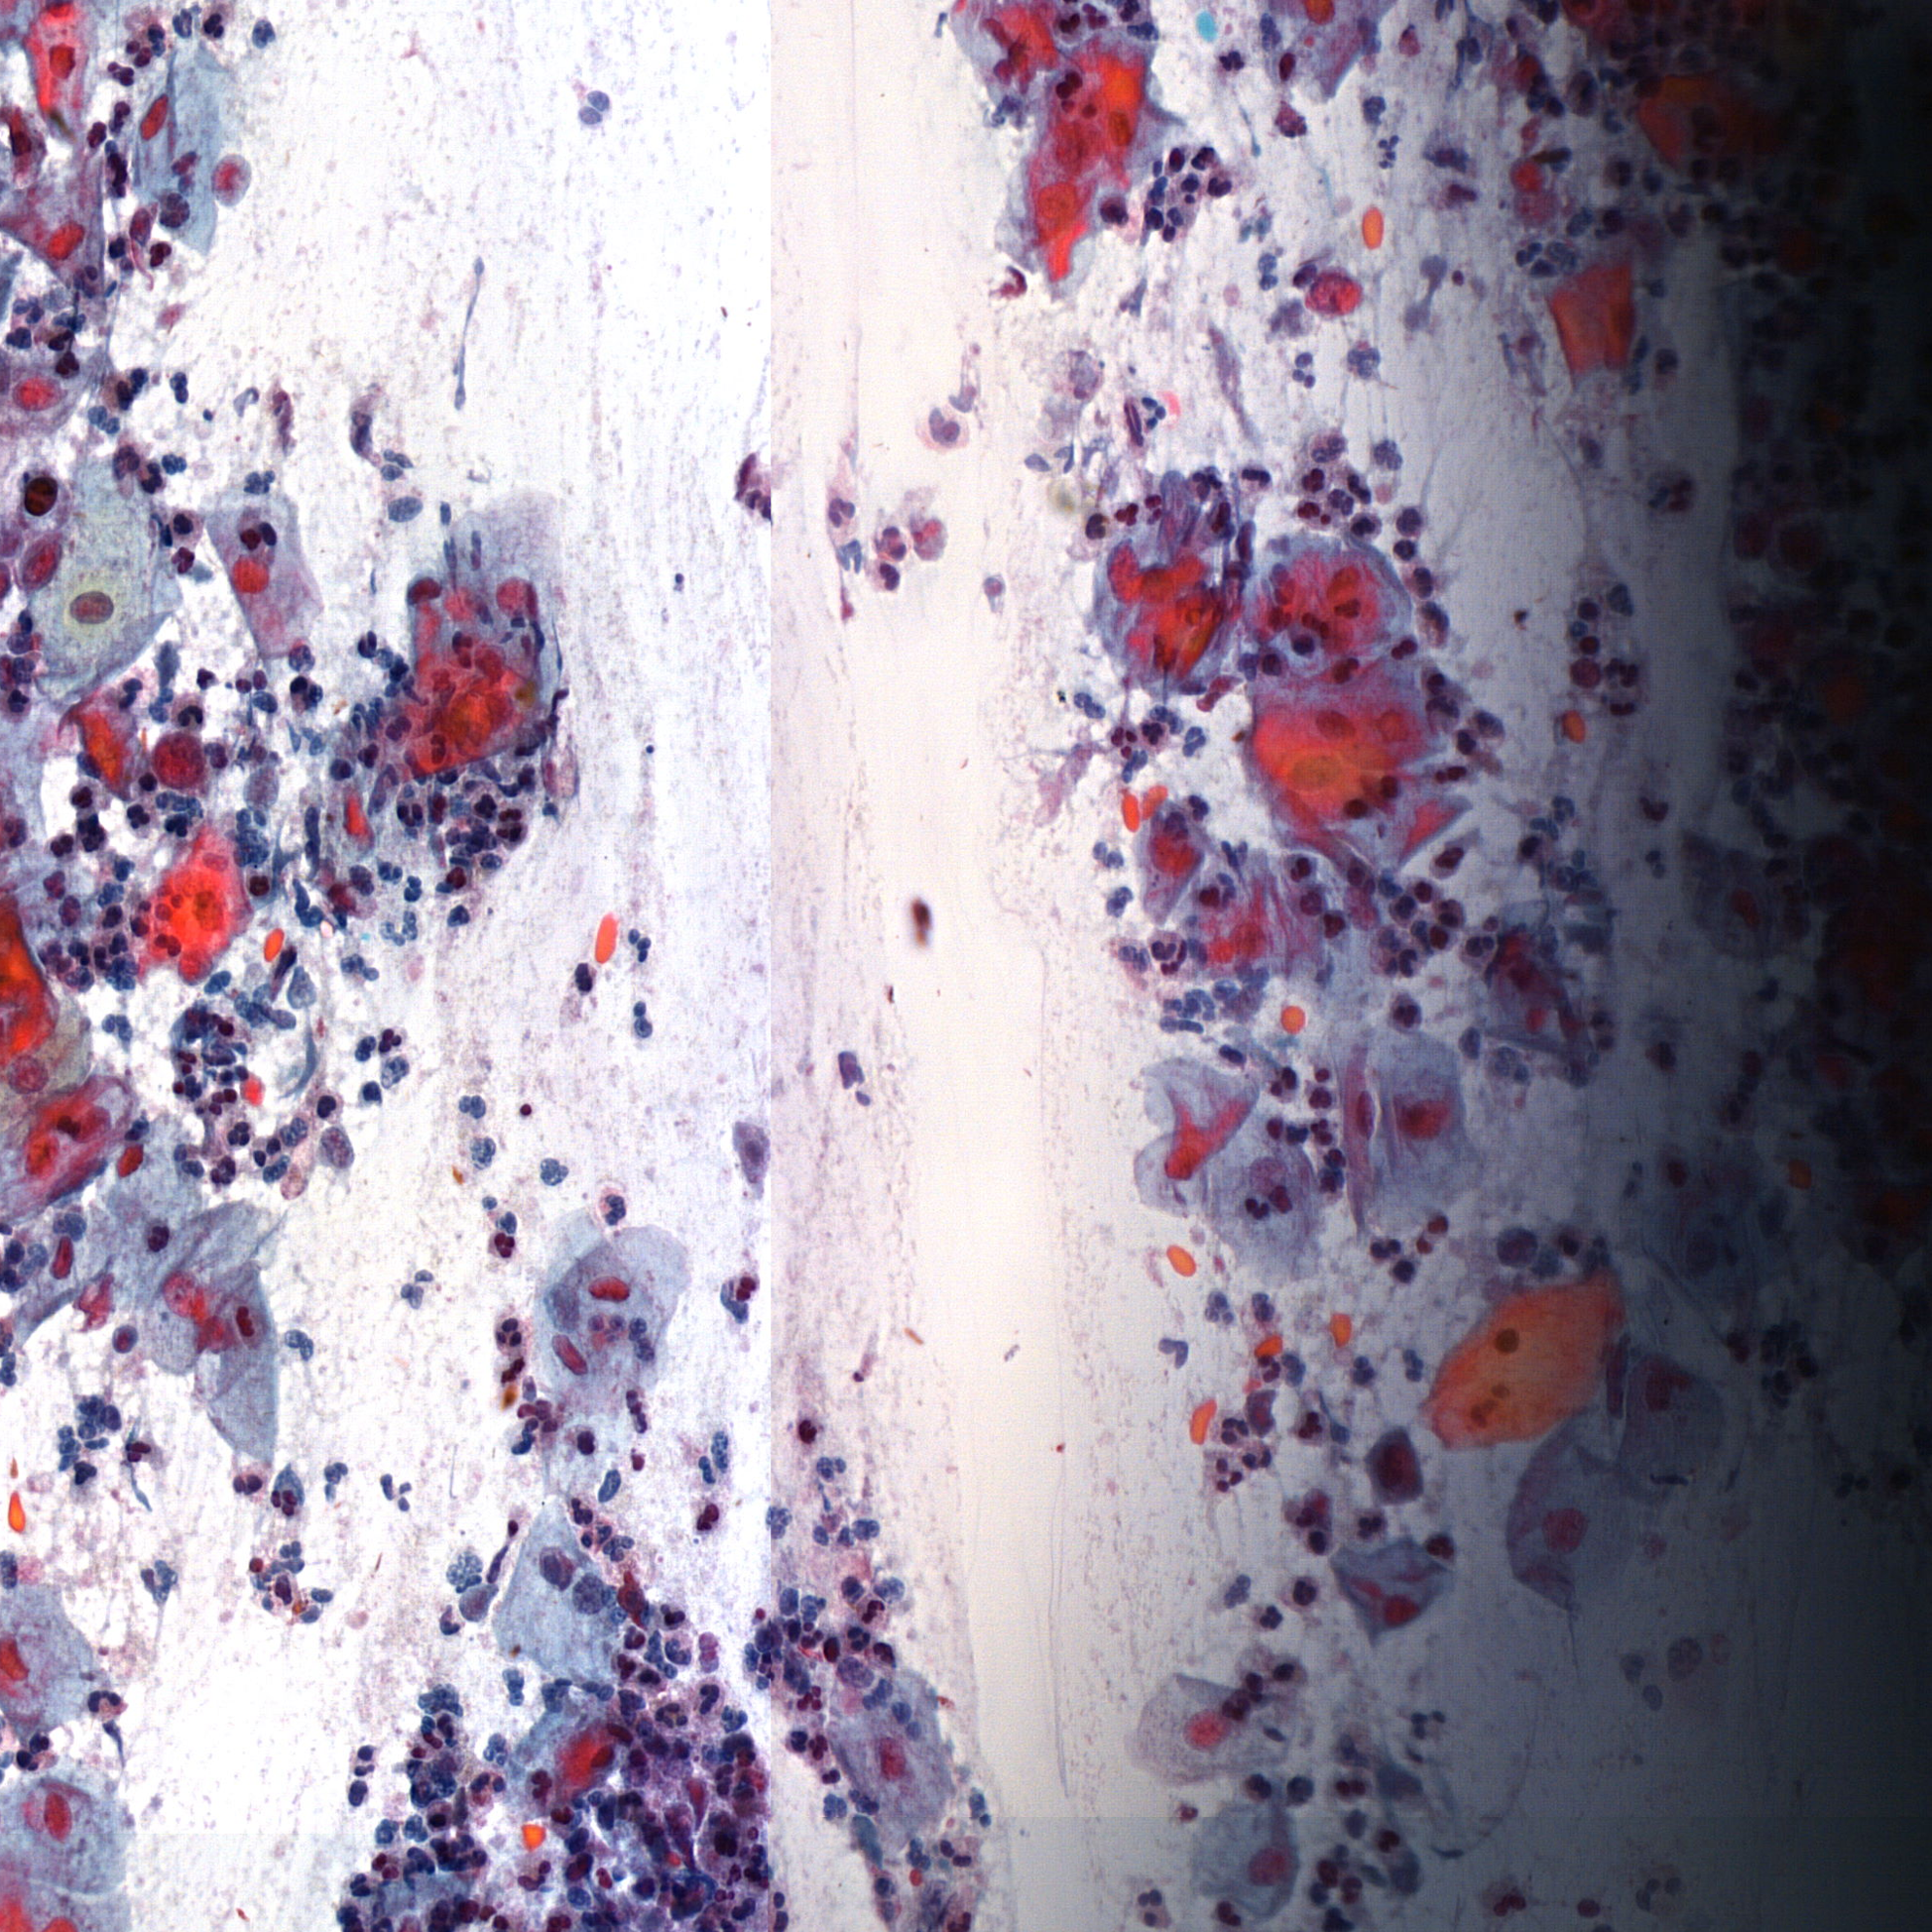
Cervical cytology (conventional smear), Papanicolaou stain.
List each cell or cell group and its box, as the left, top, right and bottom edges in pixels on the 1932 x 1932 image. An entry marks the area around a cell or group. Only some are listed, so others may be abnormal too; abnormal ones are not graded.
1. Not interpretable: left=1140, top=0, right=1464, bottom=168
2. Abnormal epithelial cells: left=21, top=0, right=325, bottom=314
3. Abnormal epithelial cells: left=916, top=0, right=1244, bottom=320
4. Abnormal epithelial cells: left=1010, top=477, right=1327, bottom=758
5. Abnormal epithelial cells: left=272, top=526, right=616, bottom=872
6. Abnormal epithelial cells: left=25, top=769, right=343, bottom=1073
7. Not interpretable: left=1233, top=1436, right=1527, bottom=1698
8. Not interpretable: left=0, top=1508, right=197, bottom=1816